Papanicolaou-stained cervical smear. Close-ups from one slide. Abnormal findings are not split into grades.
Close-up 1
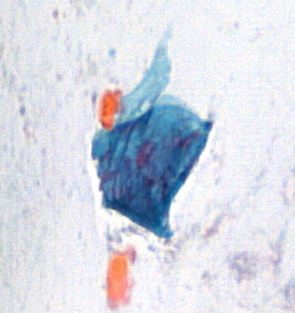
Screening result: no epithelial abnormality (NILM)
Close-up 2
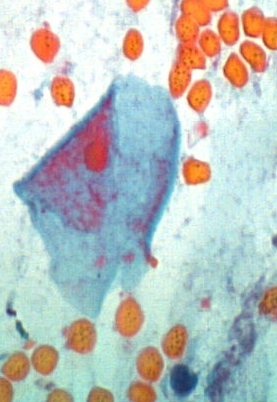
Screening result: no epithelial abnormality (NILM)
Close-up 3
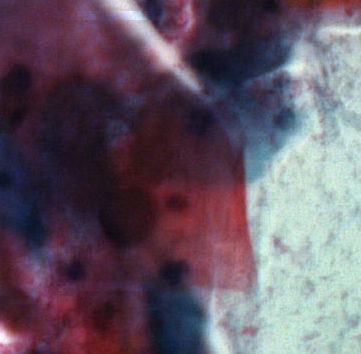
Screening result: not interpretable